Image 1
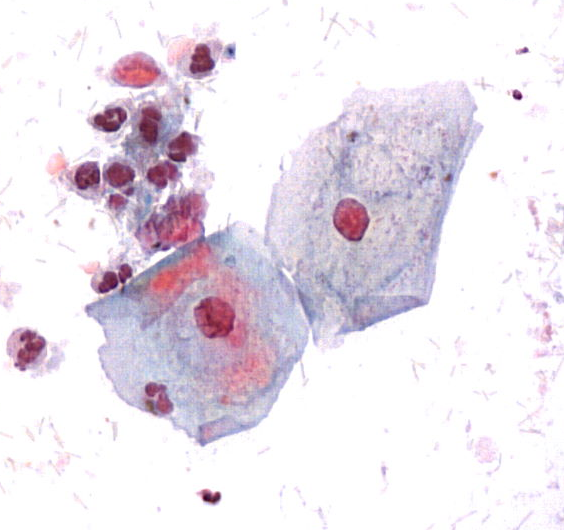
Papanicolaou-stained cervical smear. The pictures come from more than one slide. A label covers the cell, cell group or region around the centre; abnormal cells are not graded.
Screening result: no epithelial abnormality (NILM)
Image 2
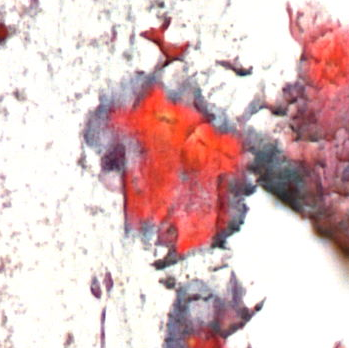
Screening result: not suitable for evaluation
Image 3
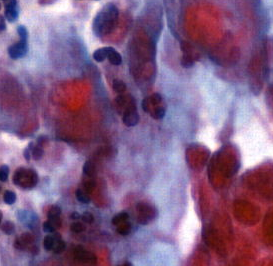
Screening result: abnormal epithelial cells
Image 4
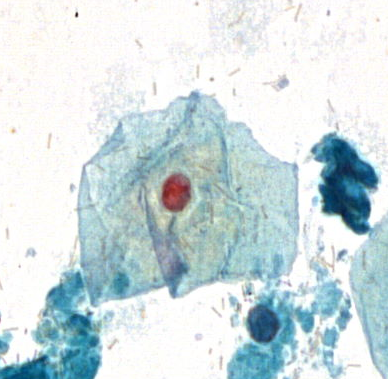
Screening result: no epithelial abnormality (NILM)
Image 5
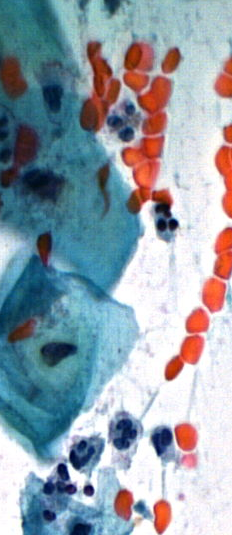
Screening result: no epithelial abnormality (NILM)